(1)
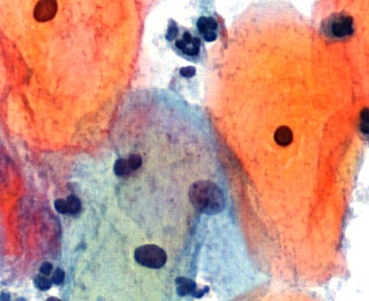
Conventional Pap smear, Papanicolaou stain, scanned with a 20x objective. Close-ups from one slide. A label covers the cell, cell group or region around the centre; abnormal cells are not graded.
Screening result: normal cells (NILM)
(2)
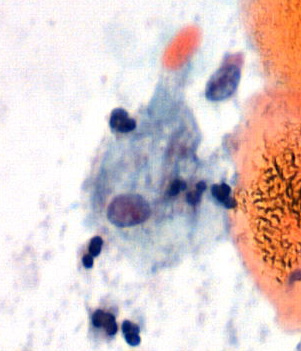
Screening result: normal cells (NILM)
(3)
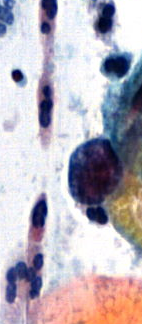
Screening result: unsuitable for assessment
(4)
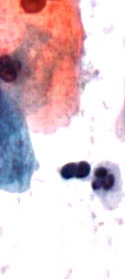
Screening result: unsuitable for assessment
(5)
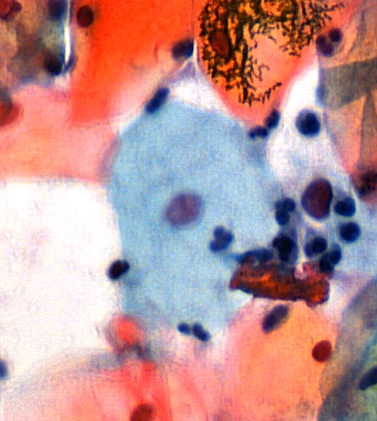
Screening result: unsuitable for assessment